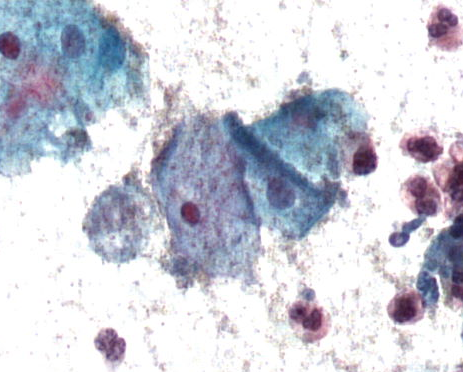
Cervical cytology (conventional smear), Papanicolaou stain.
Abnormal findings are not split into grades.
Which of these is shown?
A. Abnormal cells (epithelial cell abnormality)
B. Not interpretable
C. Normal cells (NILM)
C. Normal cells (NILM)